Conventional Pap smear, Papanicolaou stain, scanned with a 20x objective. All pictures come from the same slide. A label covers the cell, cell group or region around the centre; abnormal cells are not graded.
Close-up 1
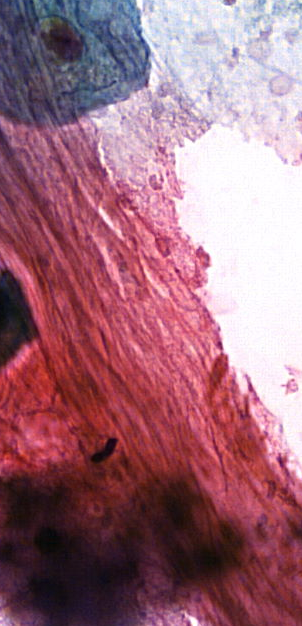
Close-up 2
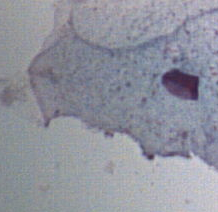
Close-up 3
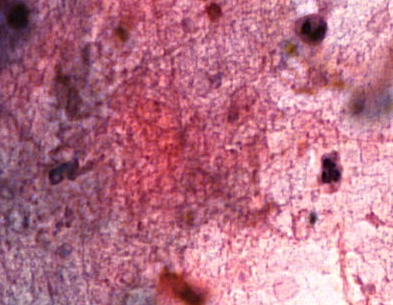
Close-up 1: unsuitable for assessment
Close-up 2: unsuitable for assessment
Close-up 3: unsuitable for assessment